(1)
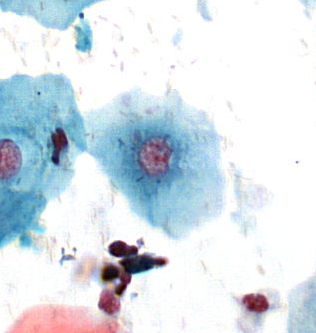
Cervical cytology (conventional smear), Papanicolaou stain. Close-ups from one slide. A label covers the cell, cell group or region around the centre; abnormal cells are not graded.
No epithelial abnormality (NILM).
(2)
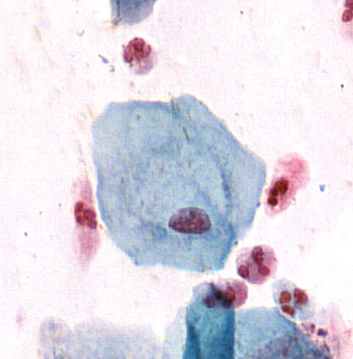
Interpretation: no epithelial abnormality (NILM).
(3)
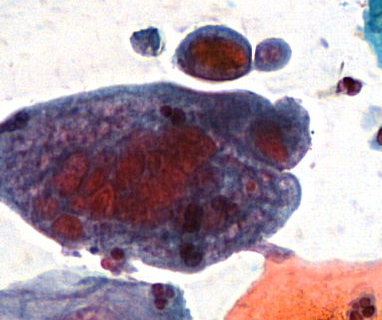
Seen here: abnormal epithelial cells.
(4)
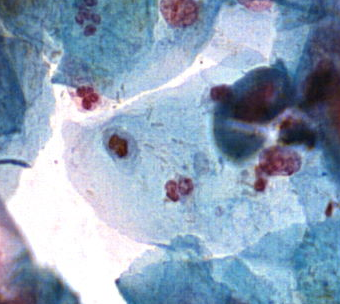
Seen here: no epithelial abnormality (NILM).
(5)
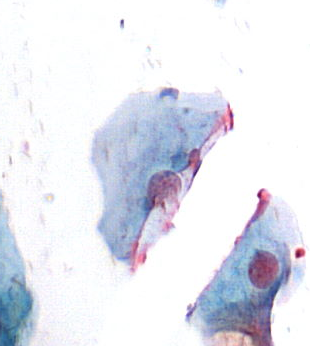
Read as no epithelial abnormality (NILM).